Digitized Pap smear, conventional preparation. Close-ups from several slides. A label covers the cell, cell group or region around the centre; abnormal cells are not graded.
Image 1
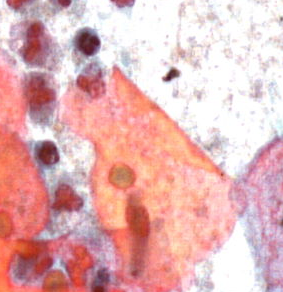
{"screening_result": "normal cells (NILM)"}
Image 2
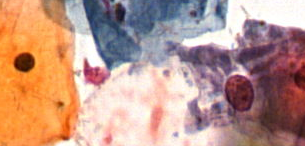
{"screening_result": "abnormal cells (epithelial cell abnormality)"}
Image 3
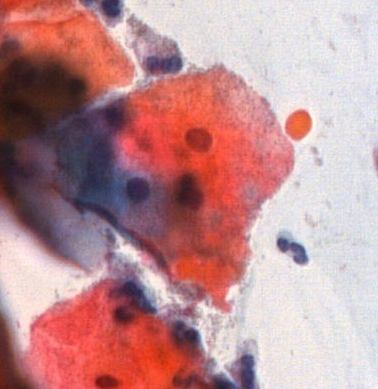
{"screening_result": "normal cells (NILM)"}